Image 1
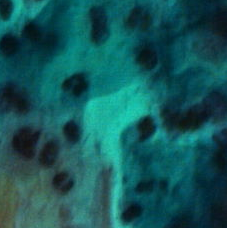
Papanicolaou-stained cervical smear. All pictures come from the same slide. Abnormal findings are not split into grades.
Unsuitable for assessment.
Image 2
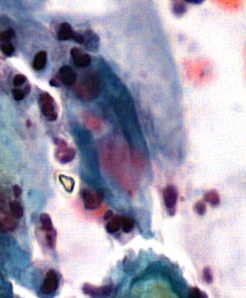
Interpretation: unsuitable for assessment.
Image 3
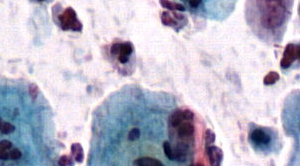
Unsuitable for assessment.
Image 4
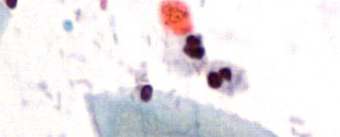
Seen here: unsuitable for assessment.
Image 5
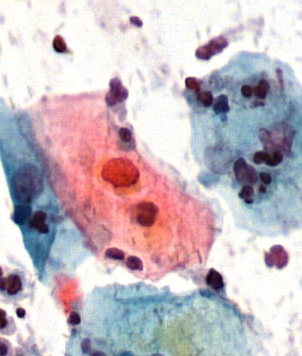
Read as normal cells (NILM).
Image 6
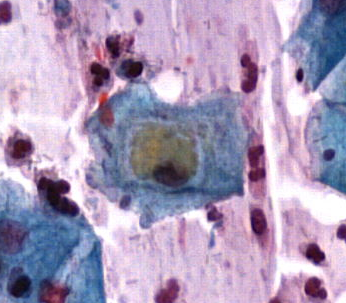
Interpretation: normal cells (NILM).
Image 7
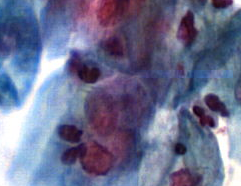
Seen here: normal cells (NILM).
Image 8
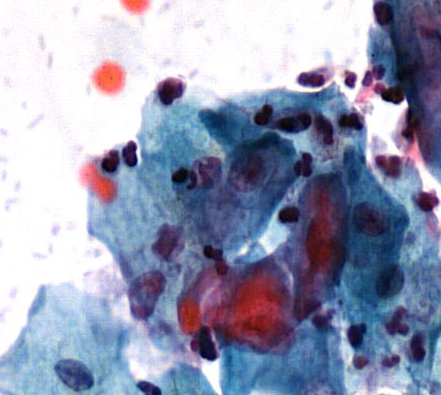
Seen here: epithelial cell abnormality.